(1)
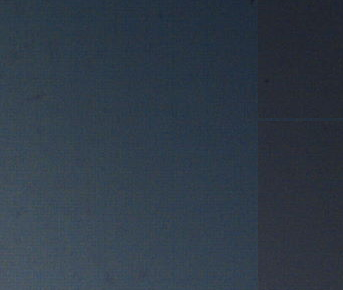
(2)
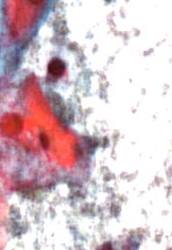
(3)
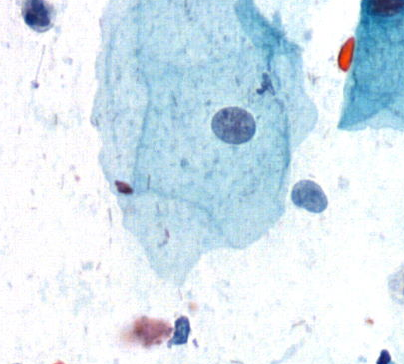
Papanicolaou-stained cervical smear.
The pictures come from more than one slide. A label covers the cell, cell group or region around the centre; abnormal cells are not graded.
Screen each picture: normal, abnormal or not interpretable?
Image 1: not interpretable
Image 2: not interpretable
Image 3: normal cells (NILM)